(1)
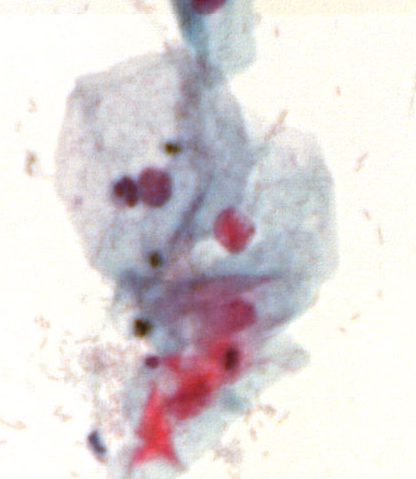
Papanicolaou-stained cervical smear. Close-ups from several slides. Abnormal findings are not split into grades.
Interpretation: unsuitable for assessment.
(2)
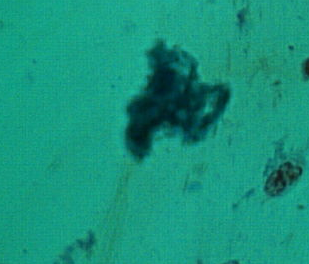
Unsuitable for assessment.
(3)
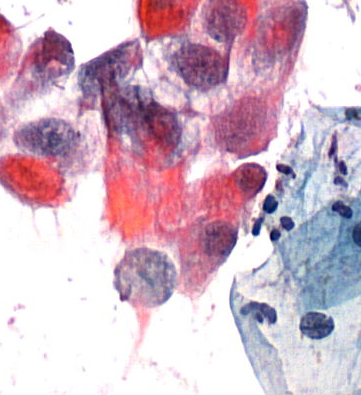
Seen here: abnormal epithelial cells.